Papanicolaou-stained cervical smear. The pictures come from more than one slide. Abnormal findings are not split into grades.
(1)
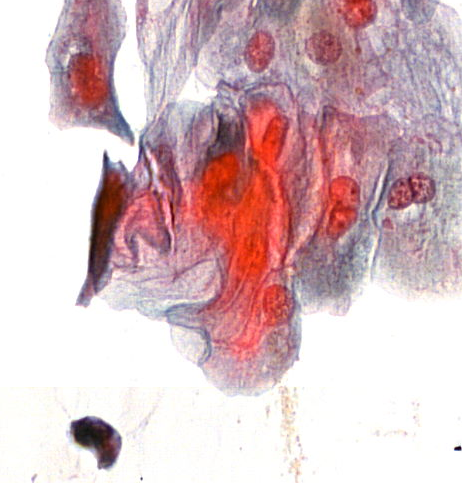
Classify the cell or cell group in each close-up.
Interpretation: abnormal epithelial cells.
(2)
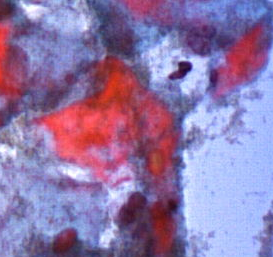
Classified as unsuitable for assessment.
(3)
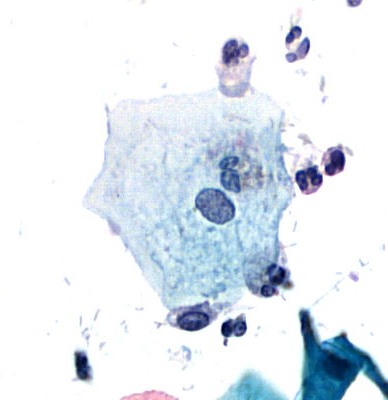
Interpretation: normal, NILM.
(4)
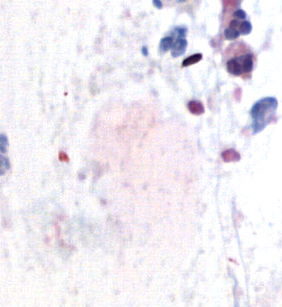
Read as unsuitable for assessment.
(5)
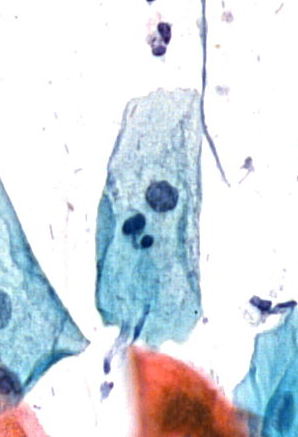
Normal, NILM.
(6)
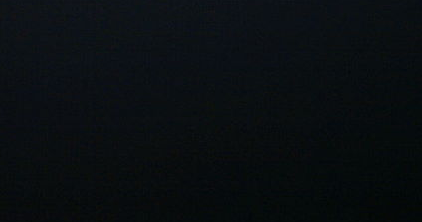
Seen here: unsuitable for assessment.